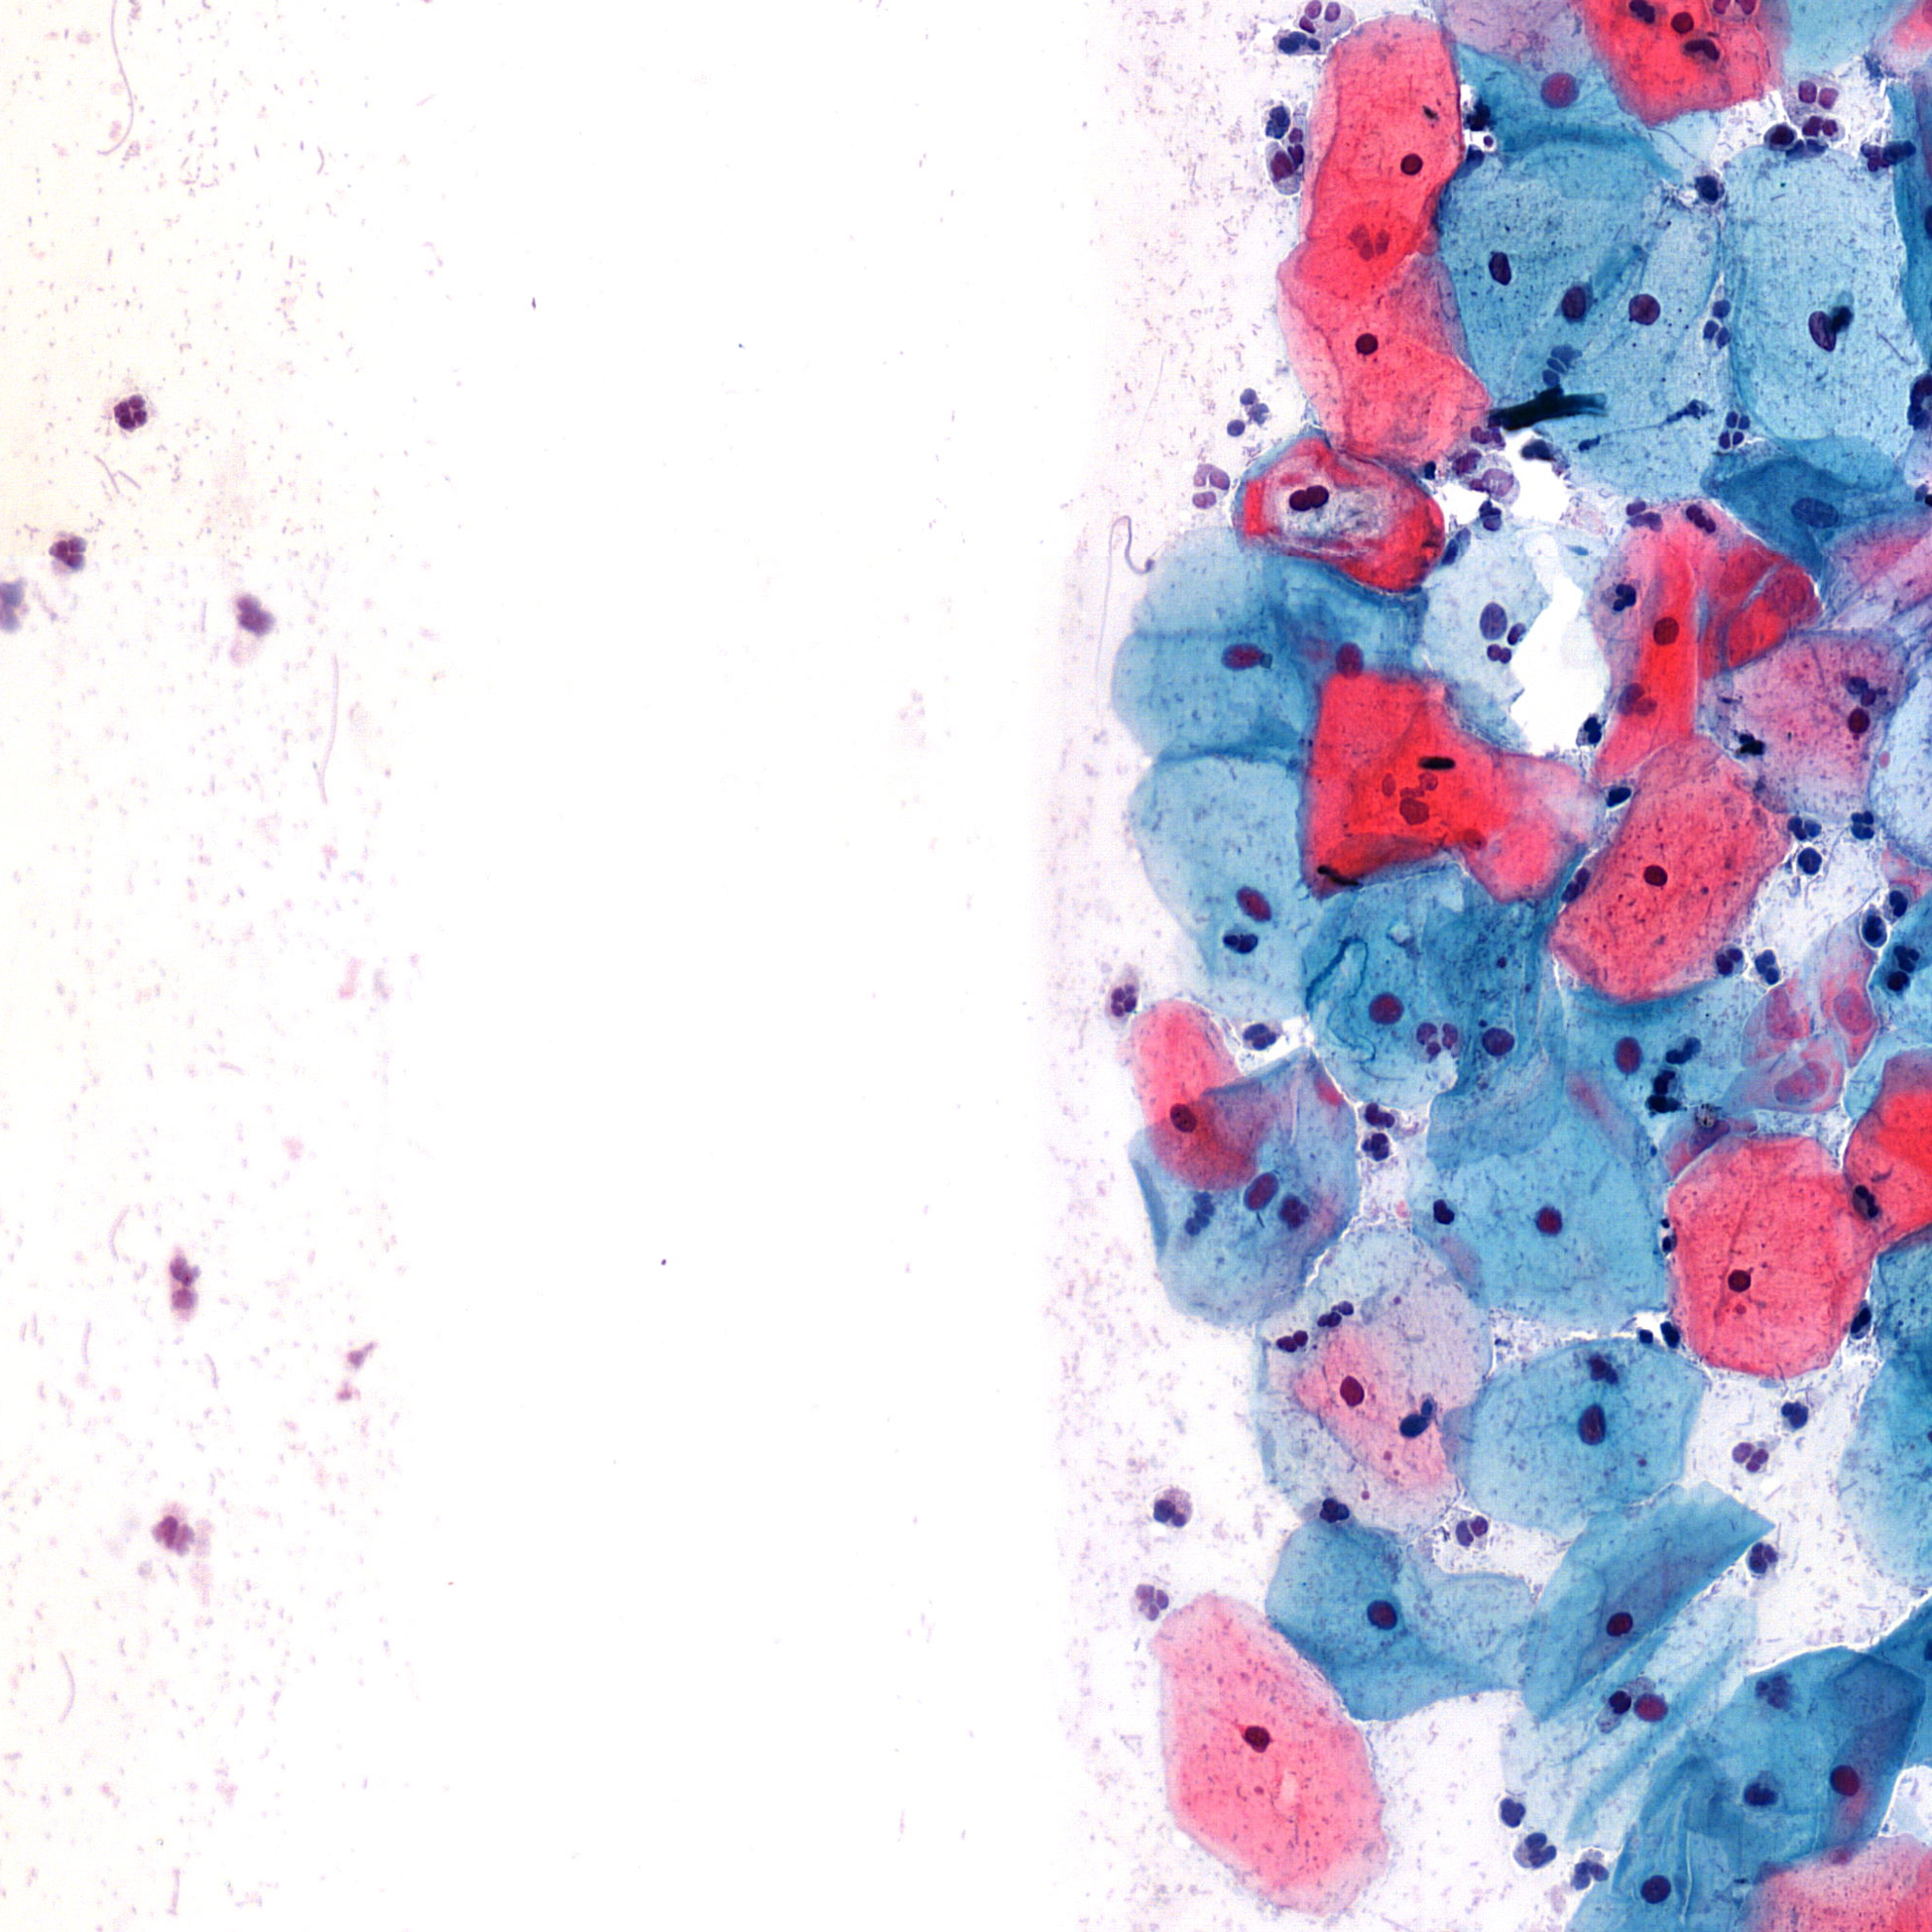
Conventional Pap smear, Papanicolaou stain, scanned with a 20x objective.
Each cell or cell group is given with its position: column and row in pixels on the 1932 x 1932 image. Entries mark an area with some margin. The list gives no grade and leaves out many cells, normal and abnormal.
- column 1595, row 388: normal cells (NILM)
- column 1481, row 783: normal cells (NILM)
- column 1333, row 1388: normal cells (NILM)